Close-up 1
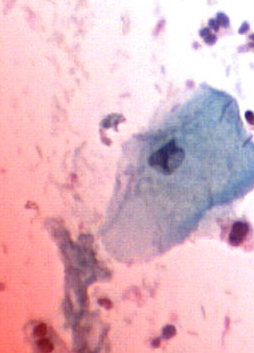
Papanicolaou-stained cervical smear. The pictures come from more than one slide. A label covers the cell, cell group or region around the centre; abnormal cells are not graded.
Screening result: normal, NILM
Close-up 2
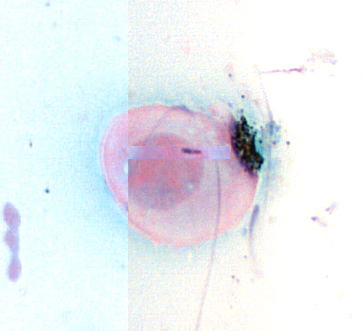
Screening result: abnormal epithelial cells
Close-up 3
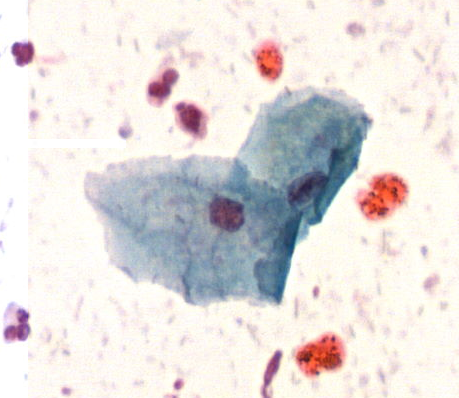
Screening result: normal, NILM
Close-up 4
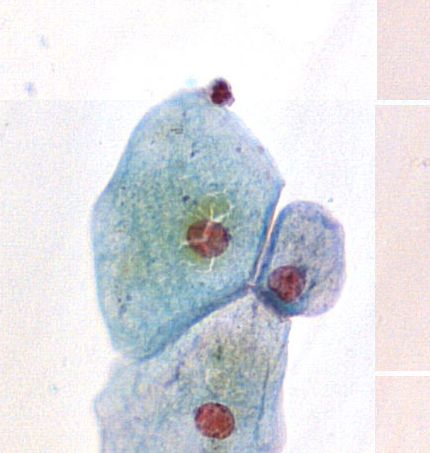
Screening result: normal, NILM
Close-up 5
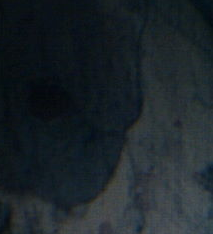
Screening result: unsuitable for assessment